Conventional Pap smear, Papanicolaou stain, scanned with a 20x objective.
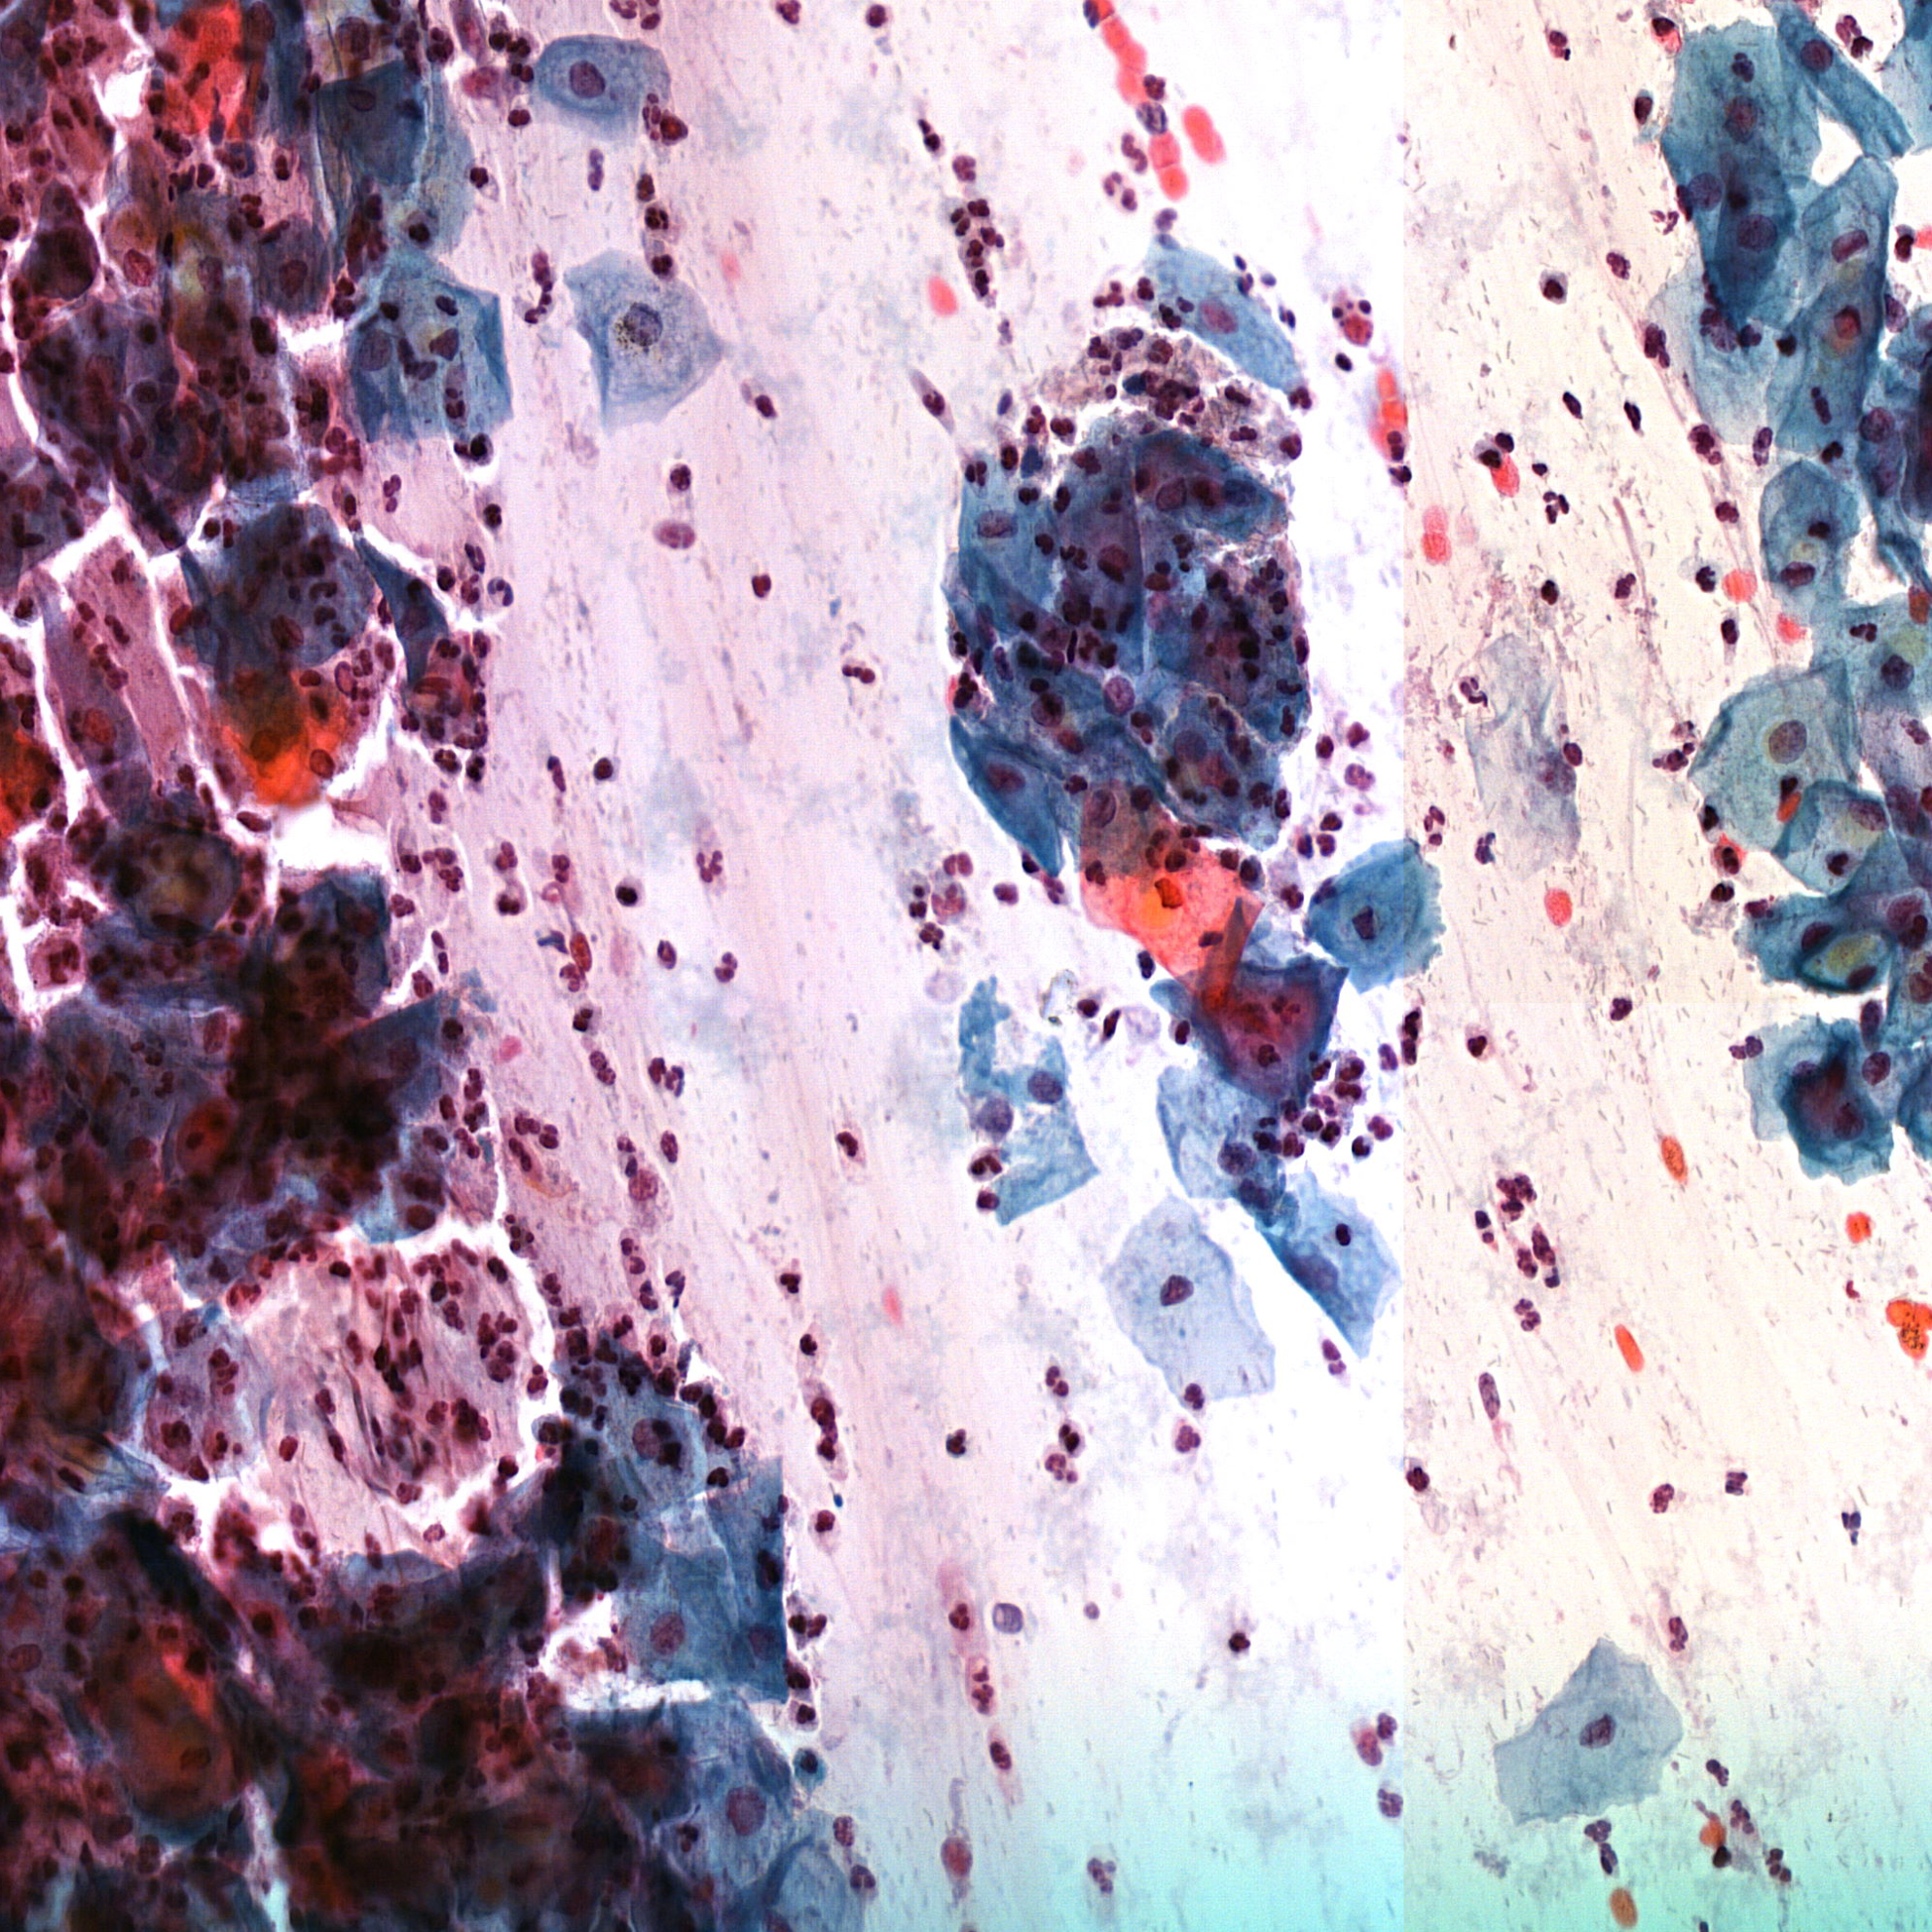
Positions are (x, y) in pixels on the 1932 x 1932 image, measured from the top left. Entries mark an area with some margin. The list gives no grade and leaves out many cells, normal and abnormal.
- (1225, 317): normal cells (NILM)
- (646, 335): normal cells (NILM)
- (435, 353): normal cells (NILM)
- (1377, 912): normal cells (NILM)
- (1818, 1101): abnormal epithelial cells
- (1191, 1303): normal cells (NILM)
- (704, 1610): normal cells (NILM)
- (1588, 1735): normal cells (NILM)